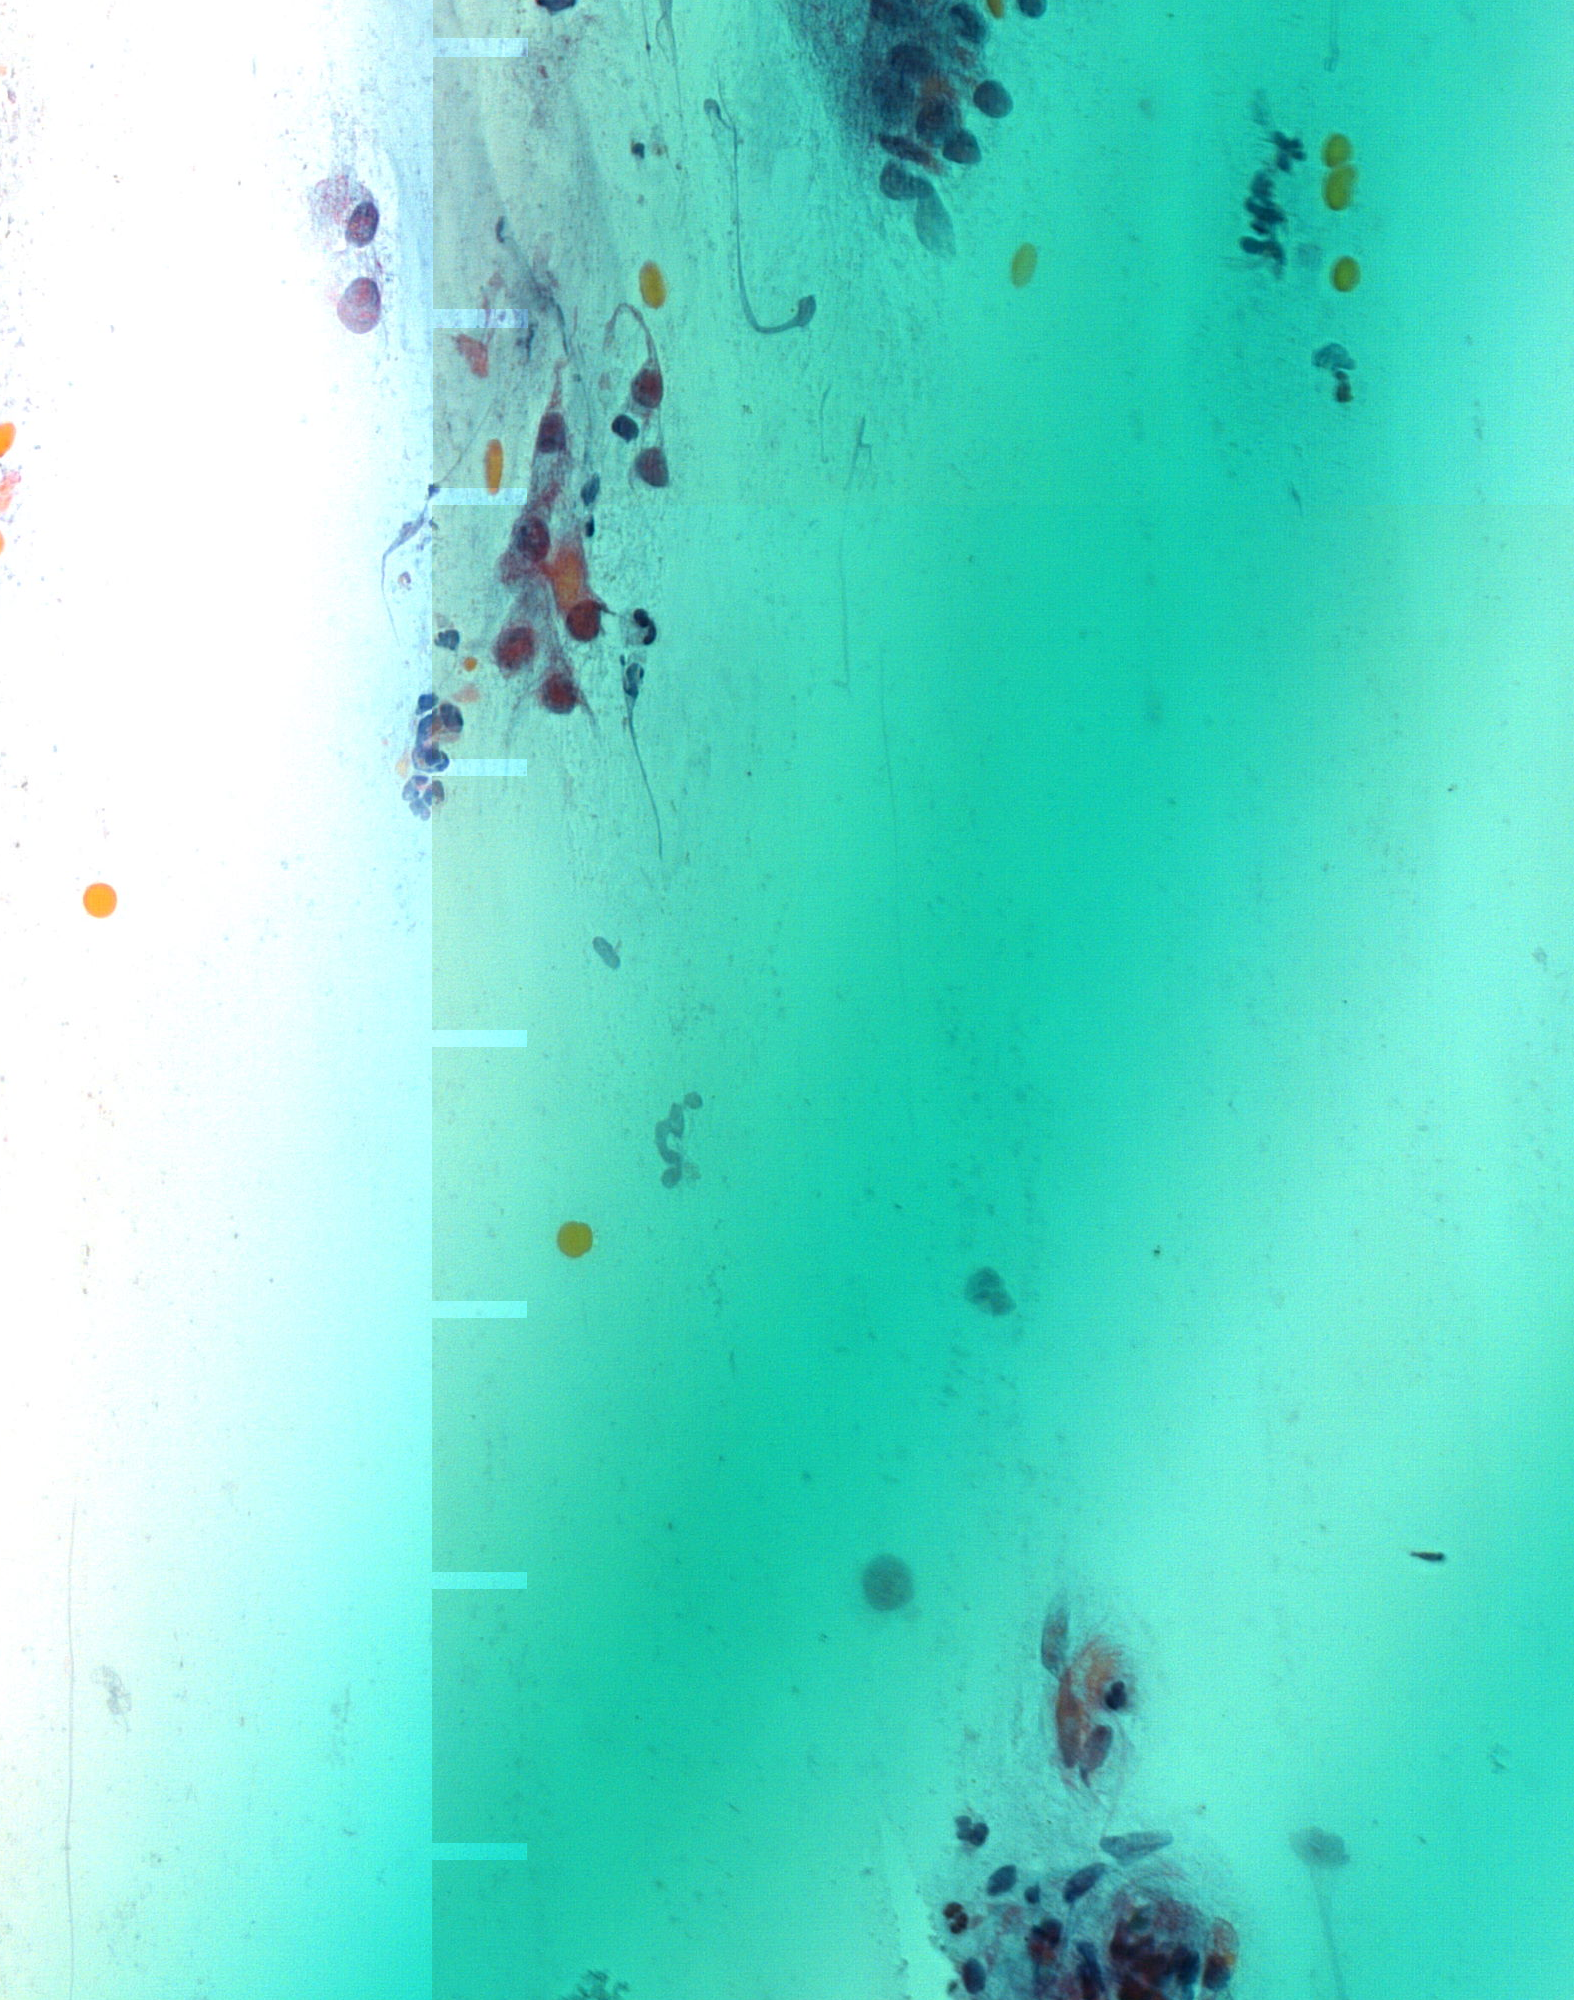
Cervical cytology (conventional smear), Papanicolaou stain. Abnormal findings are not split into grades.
Not suitable for evaluation.